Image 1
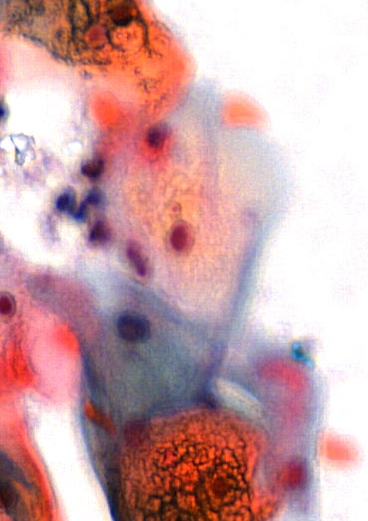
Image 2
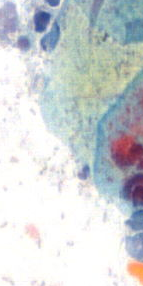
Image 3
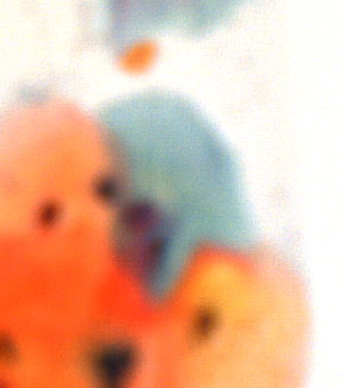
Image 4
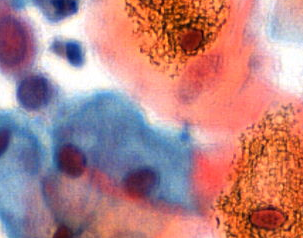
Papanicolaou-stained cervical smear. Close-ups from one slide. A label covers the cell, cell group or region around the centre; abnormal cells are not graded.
Image 1: unsuitable for assessment
Image 2: unsuitable for assessment
Image 3: unsuitable for assessment
Image 4: unsuitable for assessment